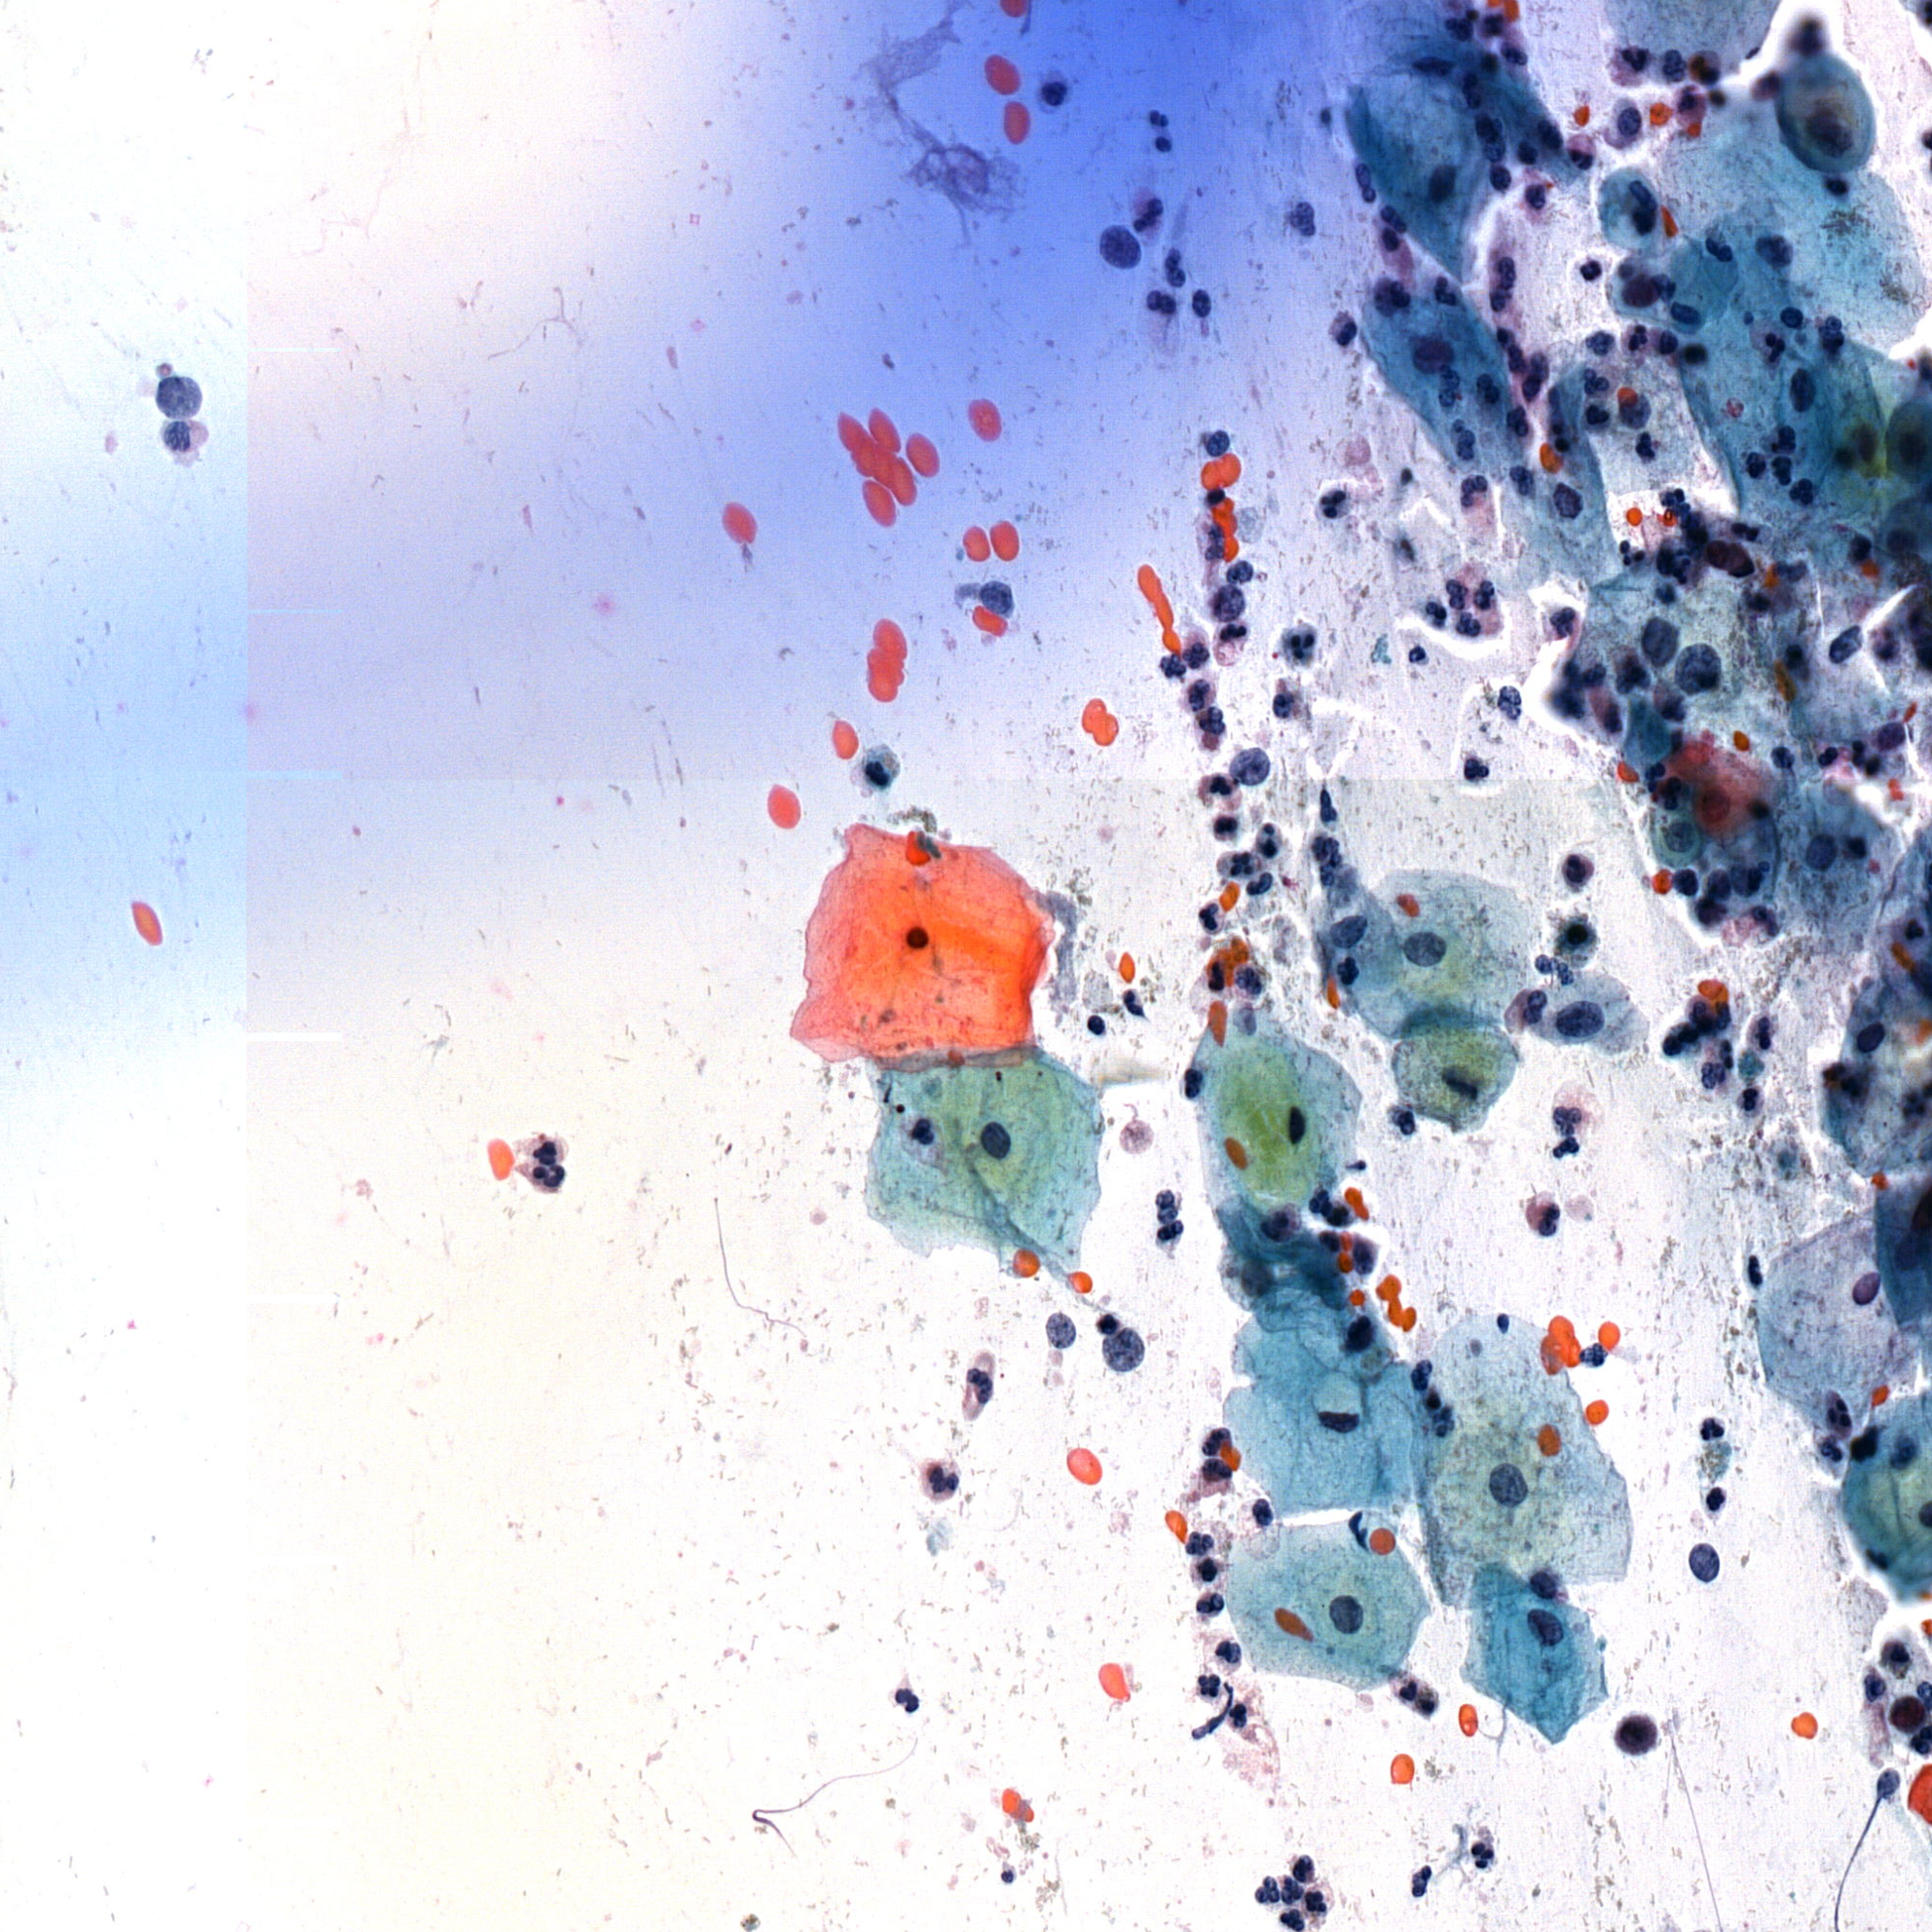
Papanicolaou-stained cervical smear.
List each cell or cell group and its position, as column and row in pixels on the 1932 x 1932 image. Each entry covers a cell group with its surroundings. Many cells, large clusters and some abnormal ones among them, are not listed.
Normal cells (NILM) at column 951, row 1054
Normal cells (NILM) at column 1307, row 1612
Normal cells (NILM) at column 1534, row 1630